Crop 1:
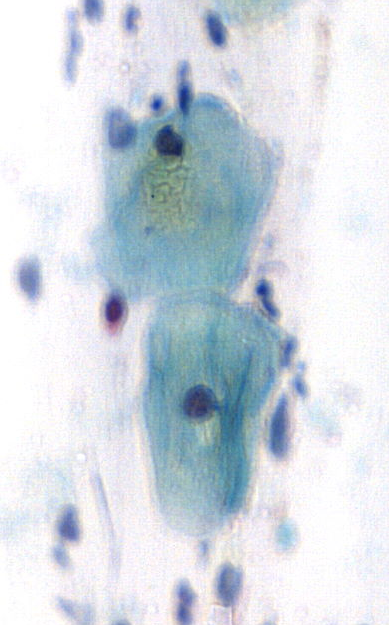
Conventional Pap smear, Papanicolaou stain, scanned with a 20x objective.
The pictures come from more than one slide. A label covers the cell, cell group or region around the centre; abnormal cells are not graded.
Screening result: unsuitable for assessment
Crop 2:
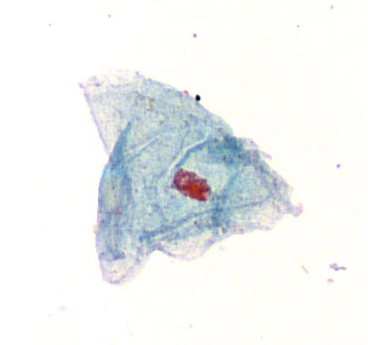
Screening result: negative for intraepithelial lesion or malignancy (NILM)
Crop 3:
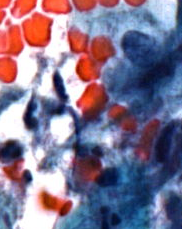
Screening result: abnormal cells (epithelial cell abnormality)
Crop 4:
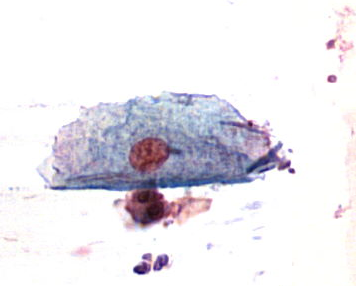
Screening result: negative for intraepithelial lesion or malignancy (NILM)